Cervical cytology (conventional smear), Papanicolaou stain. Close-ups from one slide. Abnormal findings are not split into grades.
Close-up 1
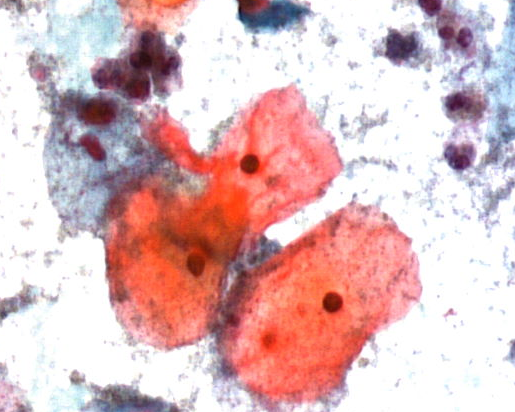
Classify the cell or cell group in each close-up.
Interpretation: negative for intraepithelial lesion or malignancy (NILM).
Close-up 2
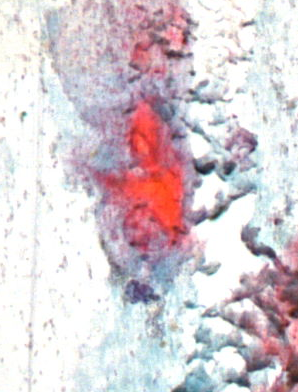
Not interpretable.